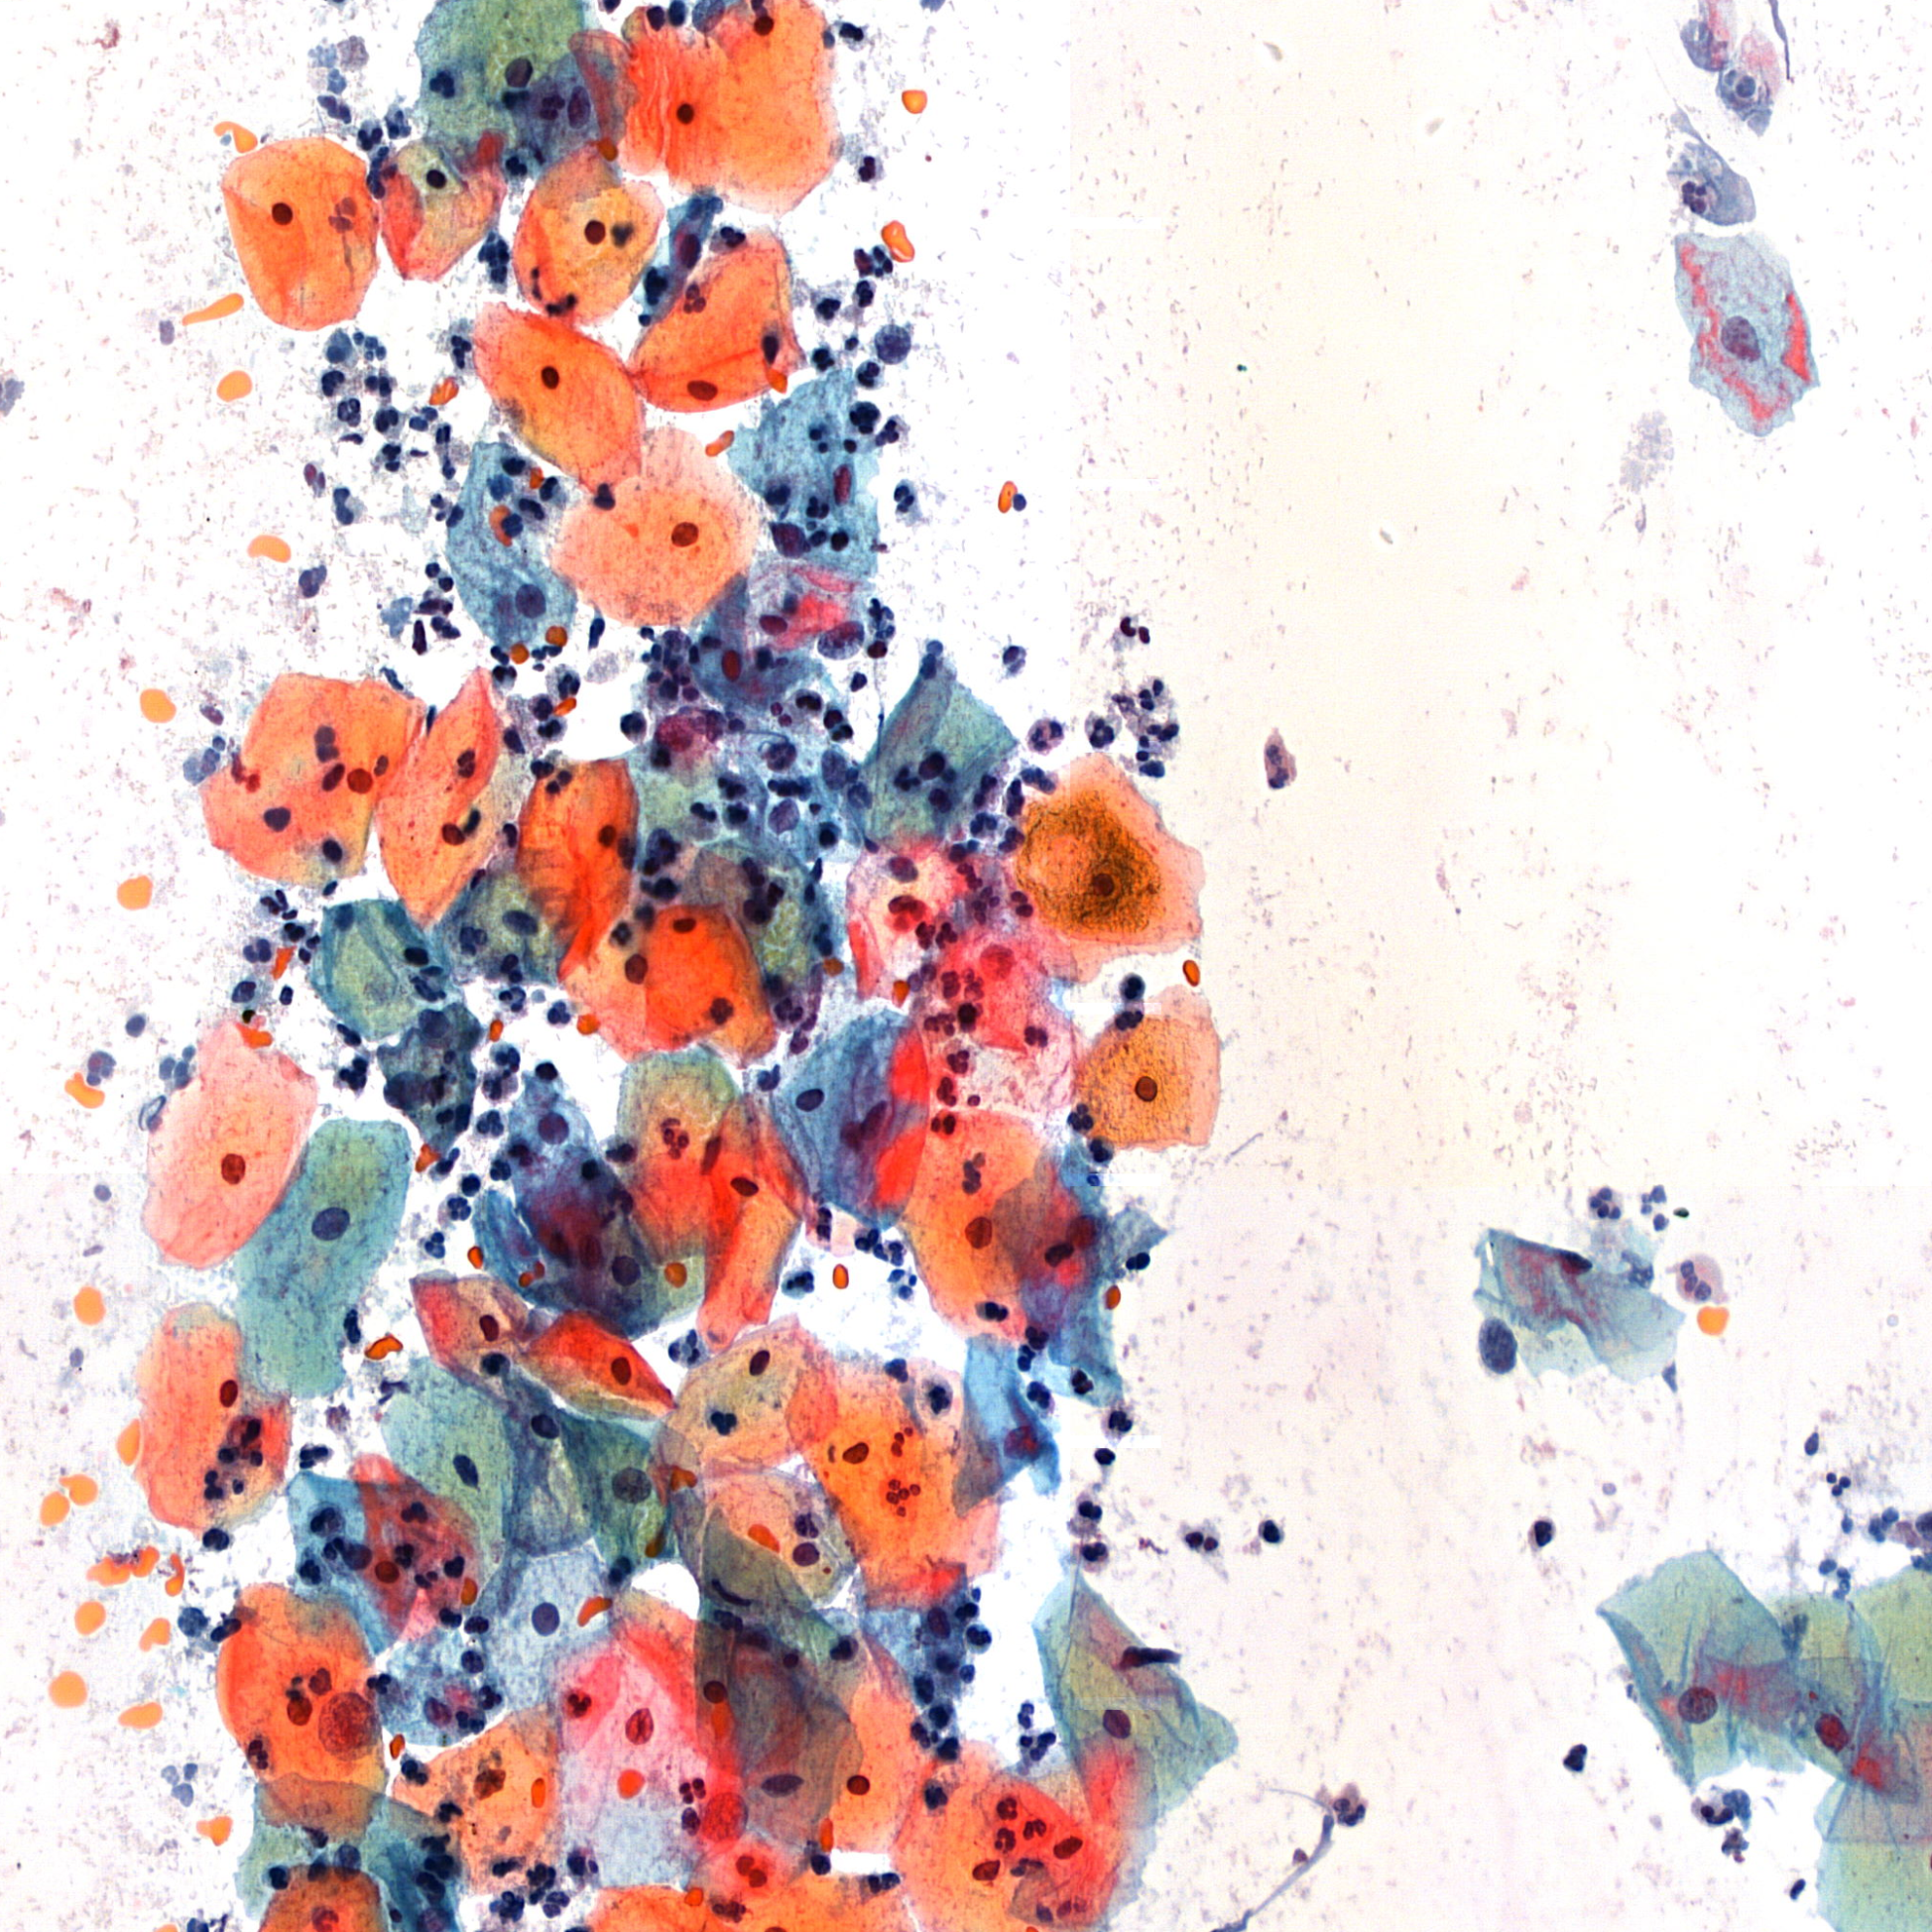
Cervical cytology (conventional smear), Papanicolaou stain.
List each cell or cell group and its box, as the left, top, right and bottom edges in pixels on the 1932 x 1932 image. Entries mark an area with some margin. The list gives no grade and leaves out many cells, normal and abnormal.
1. Negative for intraepithelial lesion or malignancy (NILM): left=360, top=372, right=663, bottom=732